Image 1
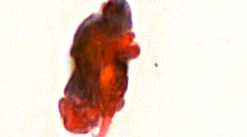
Papanicolaou-stained cervical smear.
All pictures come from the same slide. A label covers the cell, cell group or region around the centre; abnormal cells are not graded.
Screening result: not suitable for evaluation
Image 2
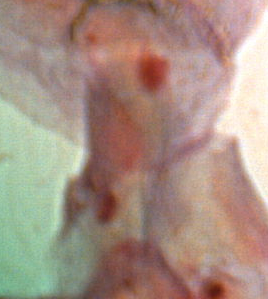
Screening result: not suitable for evaluation
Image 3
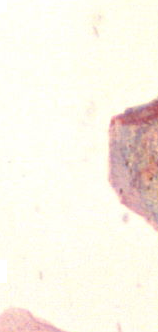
Screening result: not suitable for evaluation